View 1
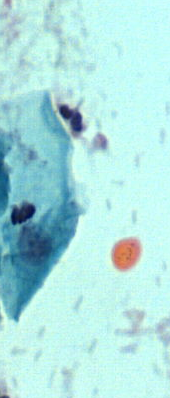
Cervical cytology (conventional smear), Papanicolaou stain.
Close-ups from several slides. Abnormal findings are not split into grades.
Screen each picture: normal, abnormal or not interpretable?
Unsuitable for assessment.
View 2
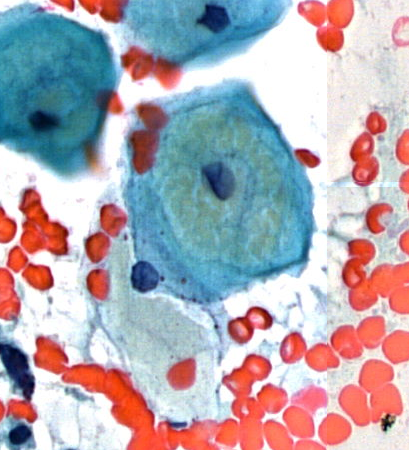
Interpretation: negative for intraepithelial lesion or malignancy (NILM).
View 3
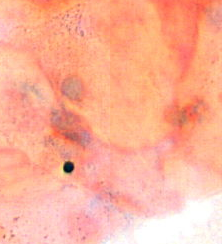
Read as unsuitable for assessment.
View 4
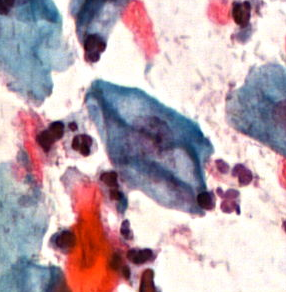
Abnormal cells (epithelial cell abnormality).